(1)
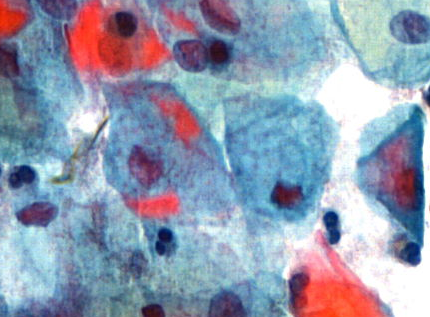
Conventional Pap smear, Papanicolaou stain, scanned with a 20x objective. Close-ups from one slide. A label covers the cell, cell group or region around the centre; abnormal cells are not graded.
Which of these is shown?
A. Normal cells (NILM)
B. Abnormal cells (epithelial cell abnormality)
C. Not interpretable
A. Normal cells (NILM)
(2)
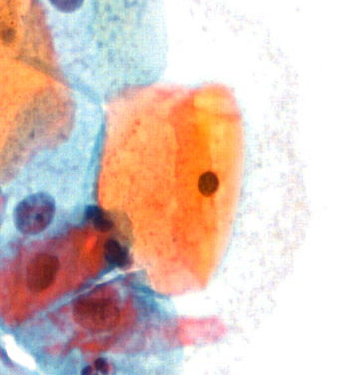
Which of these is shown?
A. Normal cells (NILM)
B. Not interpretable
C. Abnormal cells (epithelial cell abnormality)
A. Normal cells (NILM)
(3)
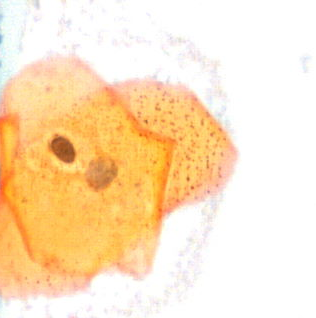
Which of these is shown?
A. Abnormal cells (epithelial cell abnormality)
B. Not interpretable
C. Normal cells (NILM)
C. Normal cells (NILM)